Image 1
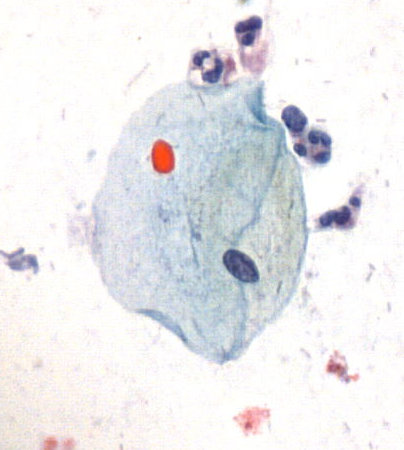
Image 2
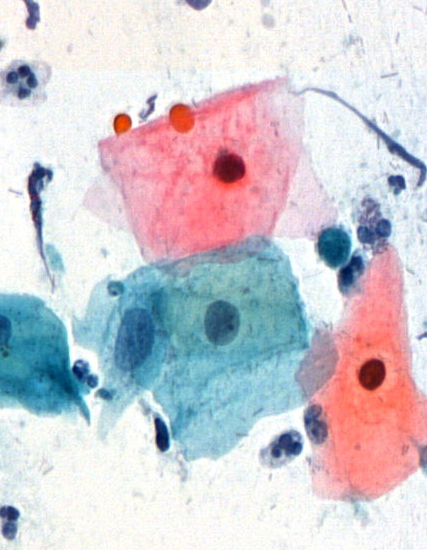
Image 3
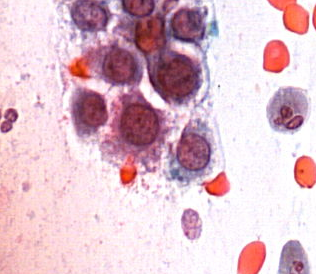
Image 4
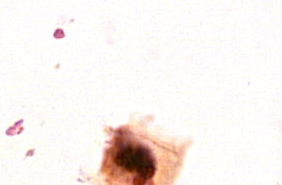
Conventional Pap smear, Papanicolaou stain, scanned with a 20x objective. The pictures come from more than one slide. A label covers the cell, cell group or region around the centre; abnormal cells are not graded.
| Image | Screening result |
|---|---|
| 1 | normal cells (NILM) |
| 2 | epithelial cell abnormality |
| 3 | normal cells (NILM) |
| 4 | unsuitable for assessment |